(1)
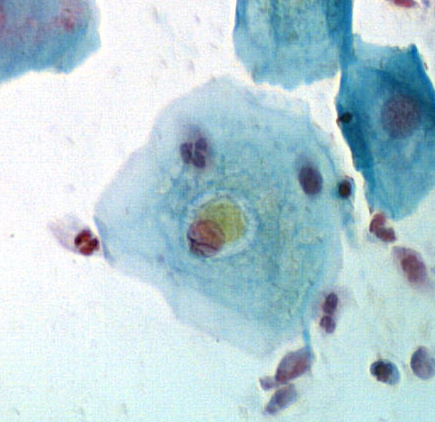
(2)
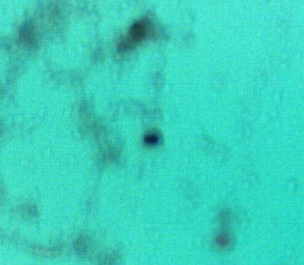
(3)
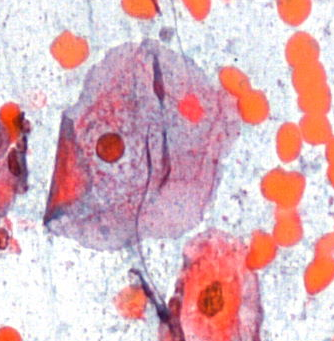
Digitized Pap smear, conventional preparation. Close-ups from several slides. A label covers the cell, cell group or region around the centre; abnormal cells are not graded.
Image 1: normal, NILM
Image 2: not interpretable
Image 3: normal, NILM